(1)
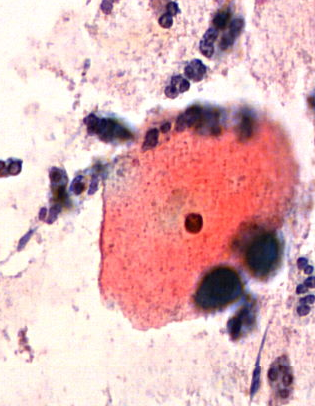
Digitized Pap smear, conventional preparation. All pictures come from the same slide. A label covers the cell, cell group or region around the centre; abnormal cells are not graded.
{"screening_result": "normal cells (NILM)"}
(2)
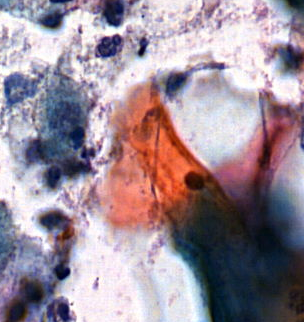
{"screening_result": "normal cells (NILM)"}
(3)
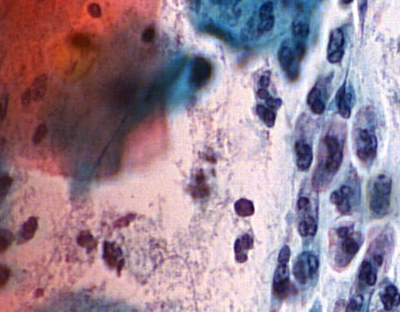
{"screening_result": "not interpretable"}
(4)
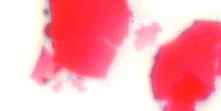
{"screening_result": "not interpretable"}
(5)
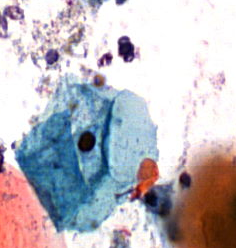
{"screening_result": "normal cells (NILM)"}